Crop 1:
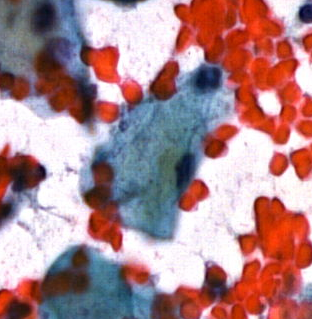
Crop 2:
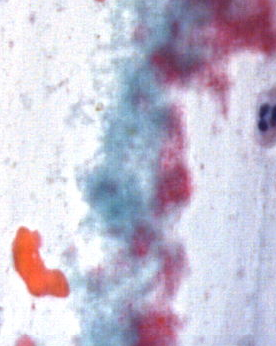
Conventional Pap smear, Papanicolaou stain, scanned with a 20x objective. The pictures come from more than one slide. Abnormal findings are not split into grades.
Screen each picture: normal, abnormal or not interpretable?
Crop 1: negative for intraepithelial lesion or malignancy (NILM)
Crop 2: not interpretable